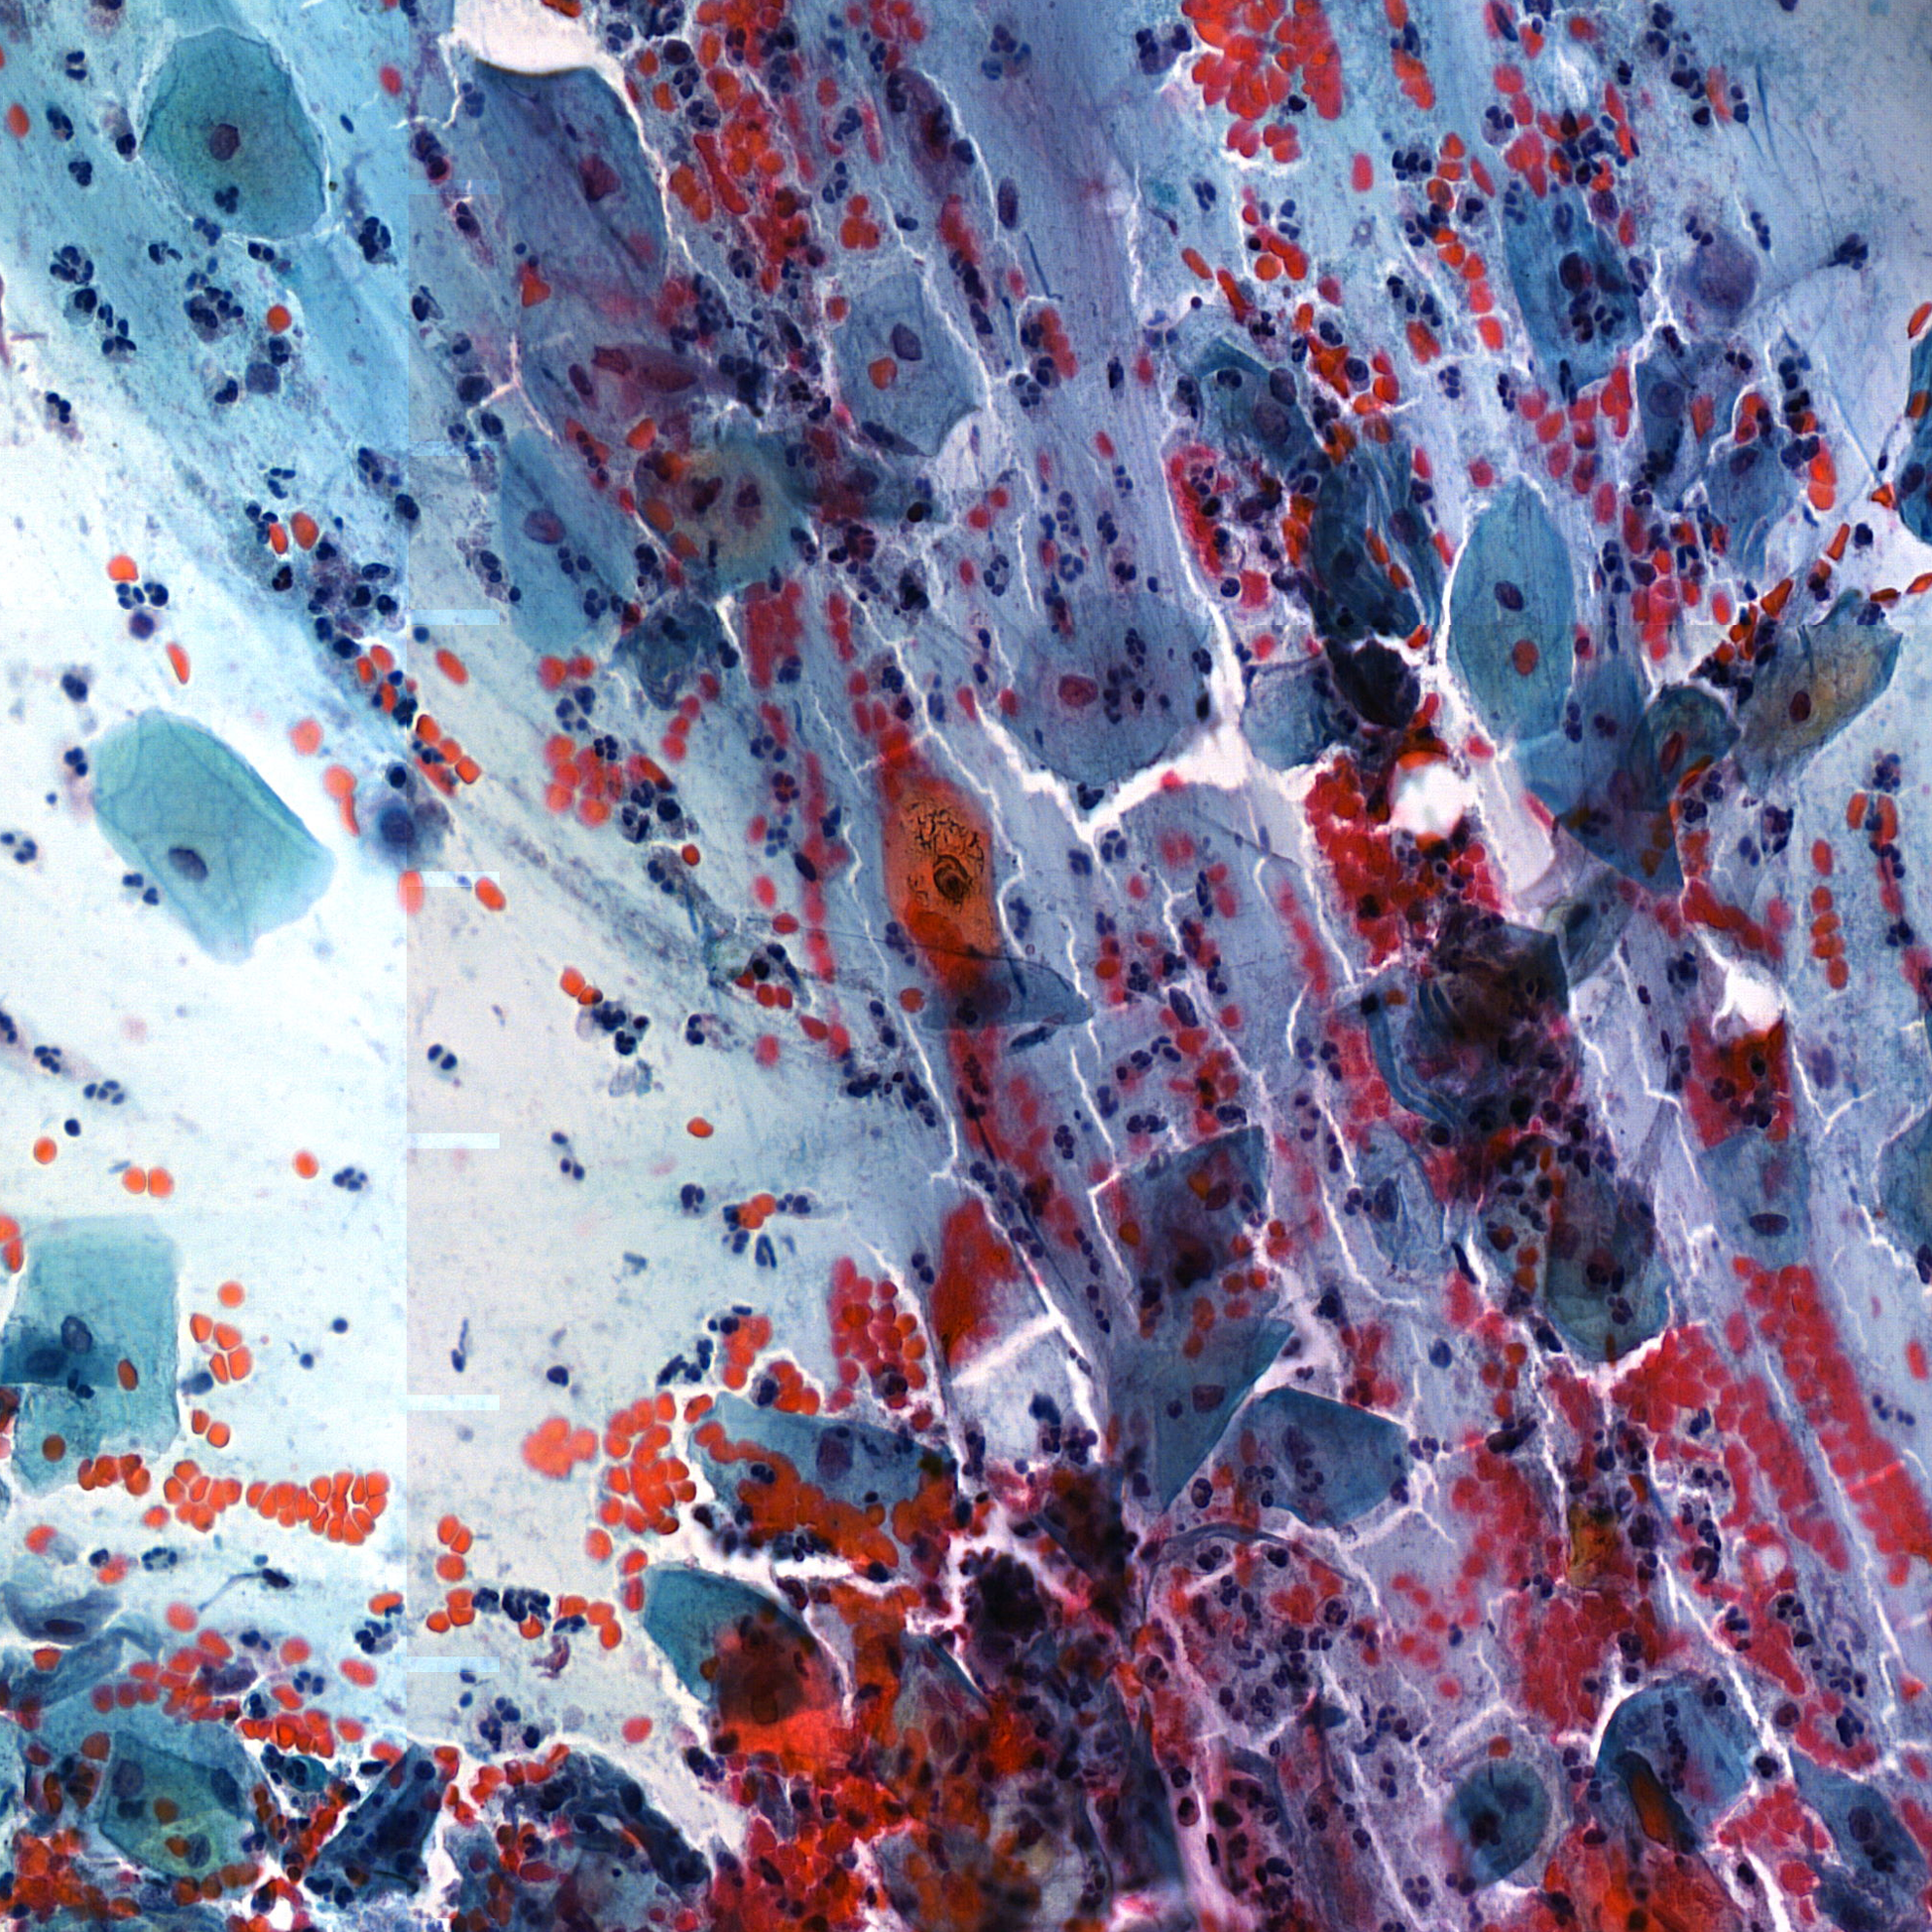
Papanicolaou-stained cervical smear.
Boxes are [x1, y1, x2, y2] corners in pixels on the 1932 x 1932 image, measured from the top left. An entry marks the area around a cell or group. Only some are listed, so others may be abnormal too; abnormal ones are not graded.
1. Normal cells (NILM): [1360, 399, 1801, 910]
2. Normal cells (NILM): [0, 622, 411, 1047]
3. Normal cells (NILM): [0, 1119, 271, 1553]
4. Normal cells (NILM): [1157, 1290, 1497, 1605]
5. Epithelial cell abnormality: [553, 1355, 919, 1641]